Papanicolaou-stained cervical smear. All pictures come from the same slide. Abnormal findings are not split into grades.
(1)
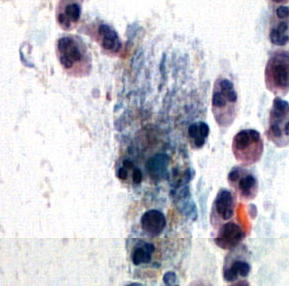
Seen here: unsuitable for assessment.
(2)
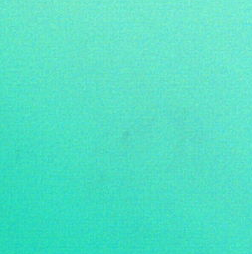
Interpretation: unsuitable for assessment.
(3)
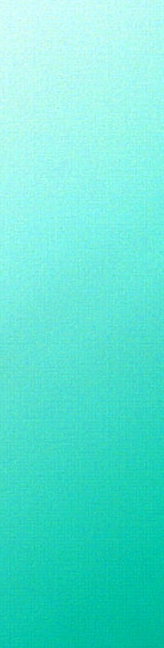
Classified as unsuitable for assessment.
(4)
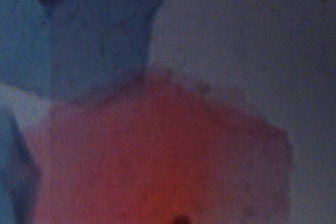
Seen here: unsuitable for assessment.
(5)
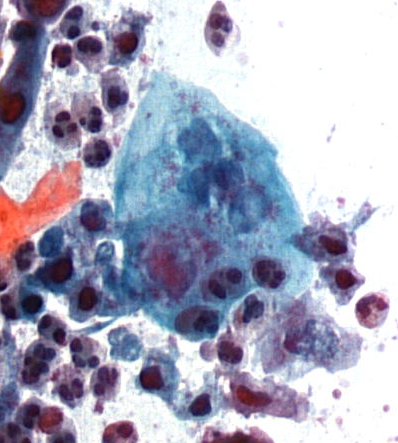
Interpretation: unsuitable for assessment.
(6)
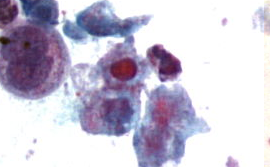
Seen here: epithelial cell abnormality.